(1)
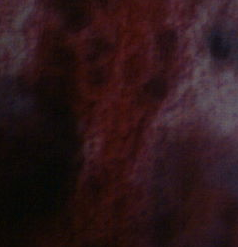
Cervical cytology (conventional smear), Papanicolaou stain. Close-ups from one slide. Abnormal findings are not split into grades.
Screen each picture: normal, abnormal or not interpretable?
Classified as unsuitable for assessment.
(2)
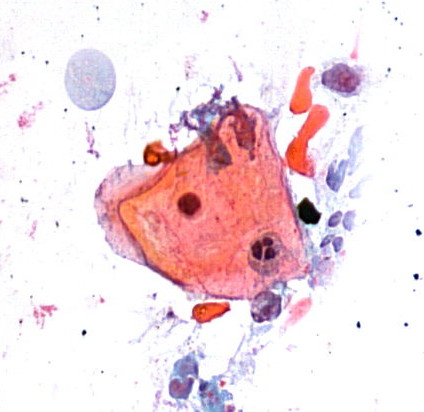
Classified as negative for intraepithelial lesion or malignancy (NILM).
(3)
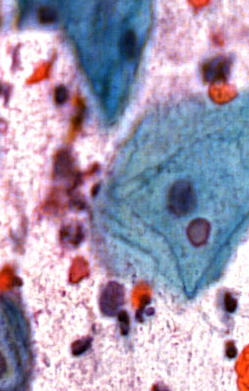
Seen here: negative for intraepithelial lesion or malignancy (NILM).
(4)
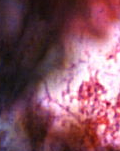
Unsuitable for assessment.
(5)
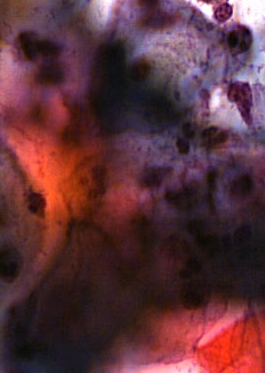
Classified as unsuitable for assessment.
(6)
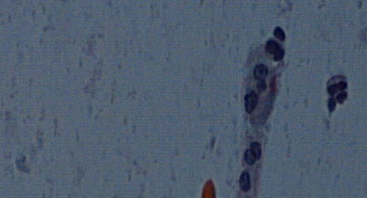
Unsuitable for assessment.